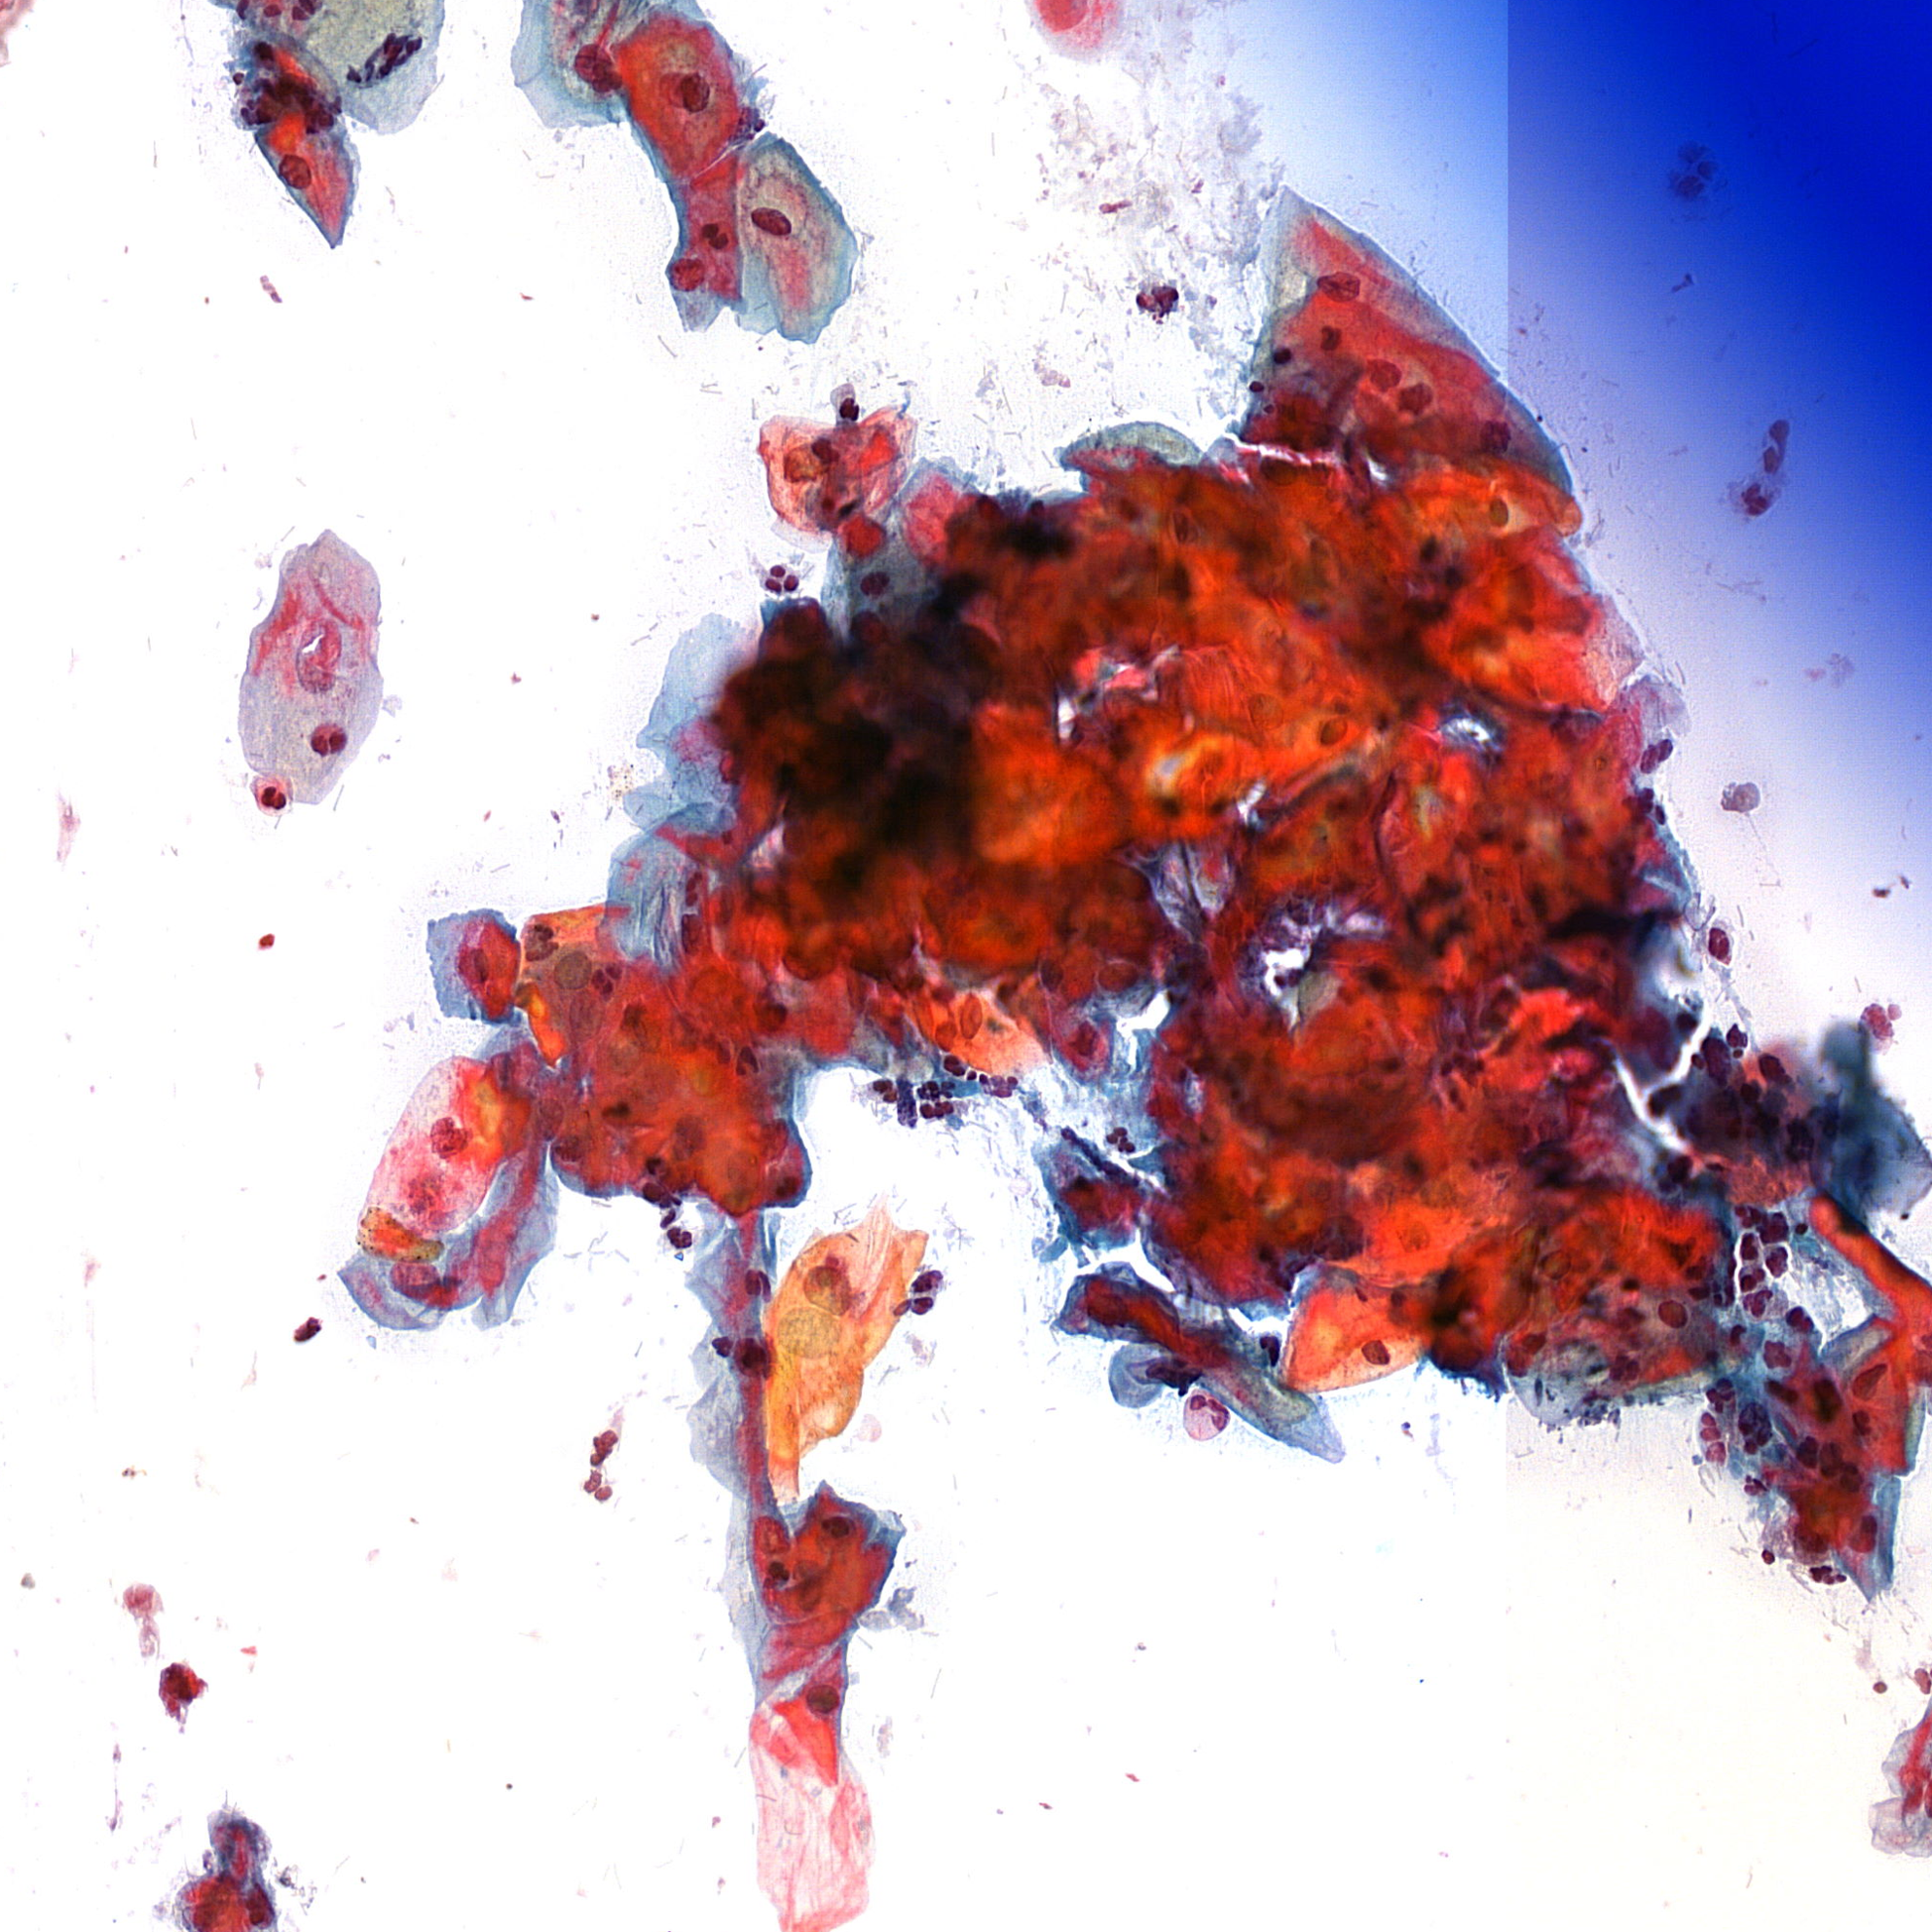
Papanicolaou-stained cervical smear.
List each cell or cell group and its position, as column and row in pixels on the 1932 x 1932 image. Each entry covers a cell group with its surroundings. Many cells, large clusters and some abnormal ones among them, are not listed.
Epithelial cell abnormality: column 311, row 668
No epithelial abnormality (NILM): column 342, row 153; column 1292, row 352; column 1897, row 1405